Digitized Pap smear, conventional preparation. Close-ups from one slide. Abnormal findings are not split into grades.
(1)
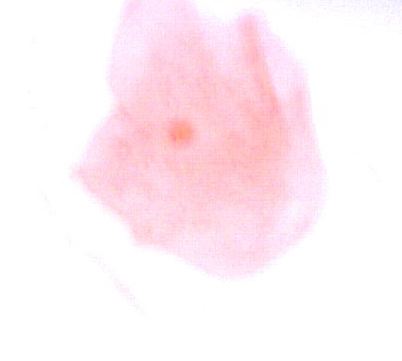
Seen here: not interpretable.
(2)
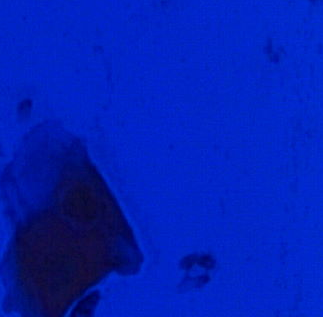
Classified as not interpretable.
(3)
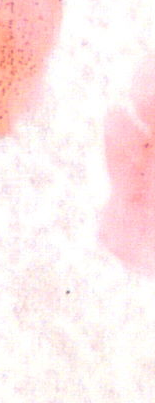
Not interpretable.
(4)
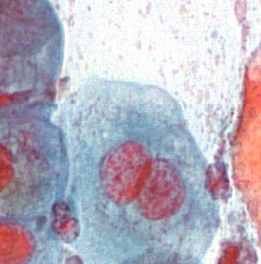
Interpretation: abnormal epithelial cells.
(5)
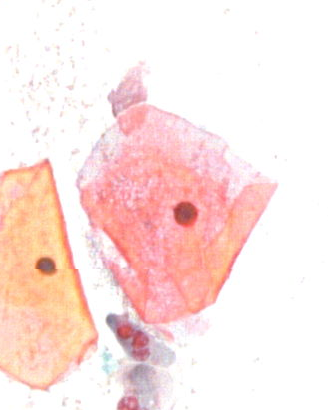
Classified as no epithelial abnormality (NILM).